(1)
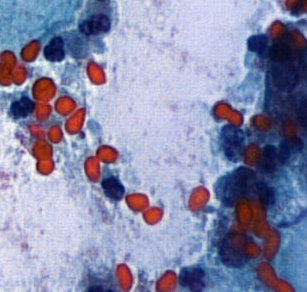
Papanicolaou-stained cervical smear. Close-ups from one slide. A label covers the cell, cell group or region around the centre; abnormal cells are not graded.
Read as not interpretable.
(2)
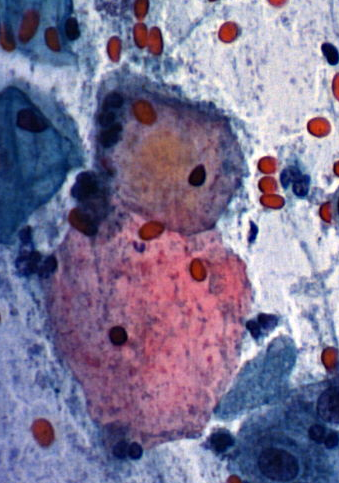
Read as normal cells (NILM).
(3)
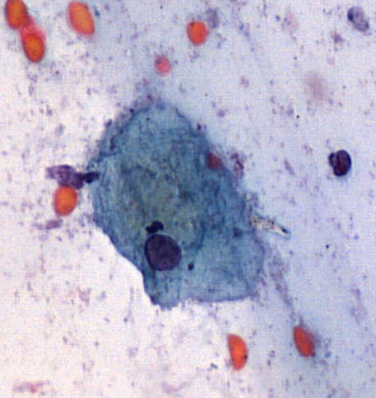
Seen here: normal cells (NILM).
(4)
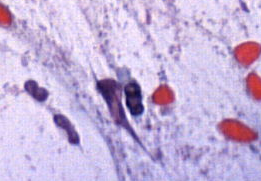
Seen here: not interpretable.
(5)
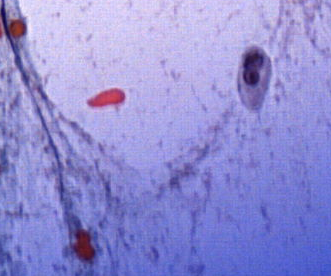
Seen here: not interpretable.
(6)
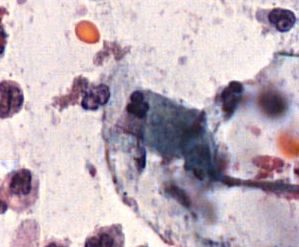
Classified as not interpretable.
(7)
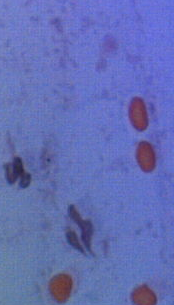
Read as not interpretable.
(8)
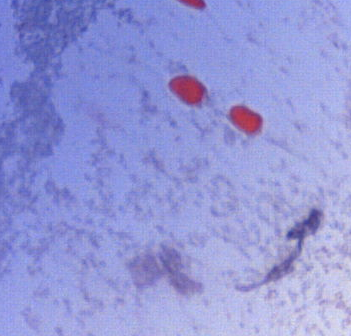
Read as not interpretable.